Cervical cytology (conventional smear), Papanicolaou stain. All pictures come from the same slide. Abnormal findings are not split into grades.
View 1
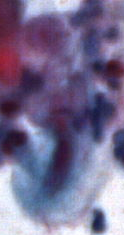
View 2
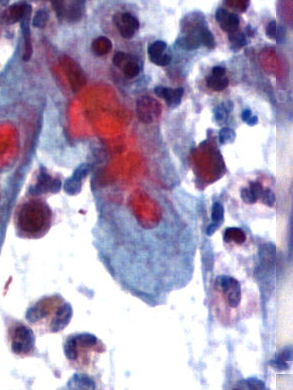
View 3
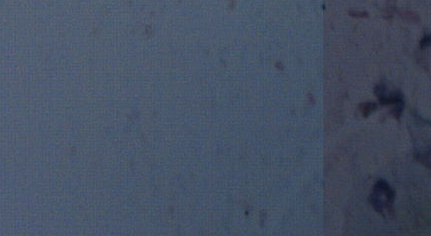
View 1: not suitable for evaluation
View 2: not suitable for evaluation
View 3: not suitable for evaluation